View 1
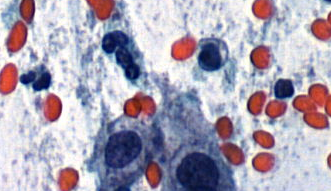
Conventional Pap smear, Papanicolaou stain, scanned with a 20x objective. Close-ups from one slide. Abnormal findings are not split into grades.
{"screening_result": "abnormal cells (epithelial cell abnormality)"}
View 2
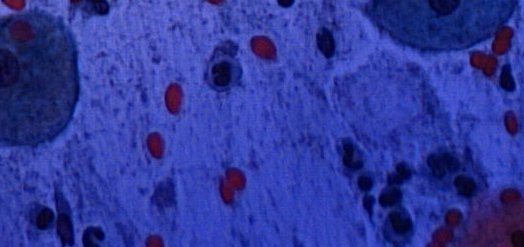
{"screening_result": "not interpretable"}
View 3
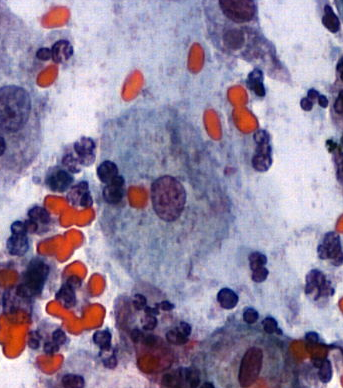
{"screening_result": "normal cells (NILM)"}
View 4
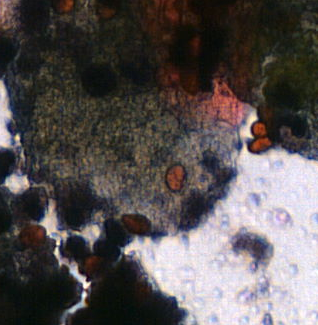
{"screening_result": "not interpretable"}
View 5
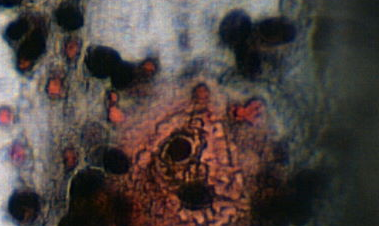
{"screening_result": "not interpretable"}
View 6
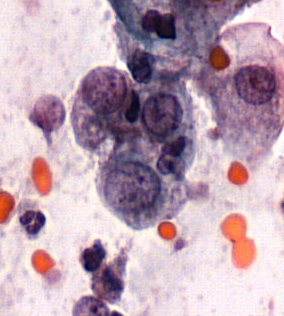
{"screening_result": "abnormal cells (epithelial cell abnormality)"}